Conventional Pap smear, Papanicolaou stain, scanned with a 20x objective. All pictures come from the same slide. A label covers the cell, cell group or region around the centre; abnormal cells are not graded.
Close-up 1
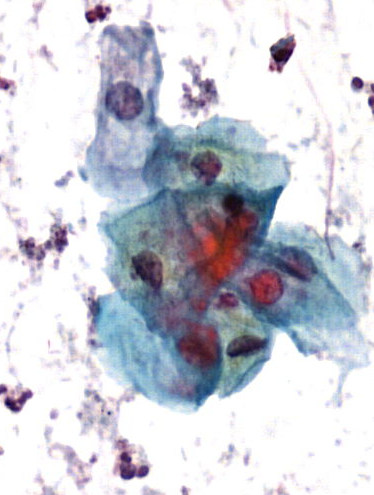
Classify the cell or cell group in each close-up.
Classified as epithelial cell abnormality.
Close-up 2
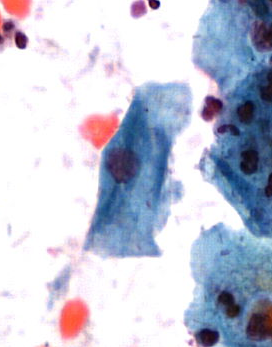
Interpretation: normal cells (NILM).
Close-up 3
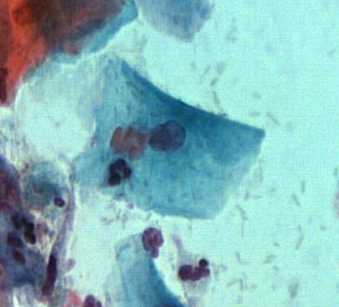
Read as normal cells (NILM).
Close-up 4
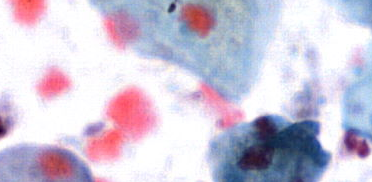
Seen here: not interpretable.
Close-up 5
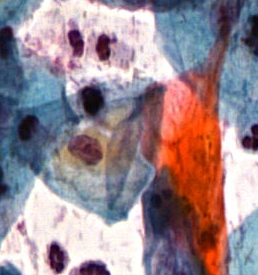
Interpretation: normal cells (NILM).
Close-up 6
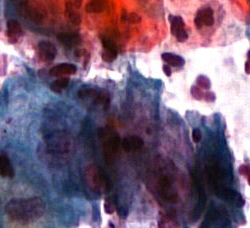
Seen here: not interpretable.